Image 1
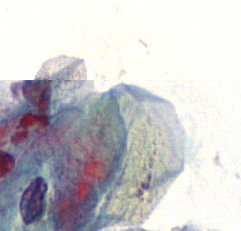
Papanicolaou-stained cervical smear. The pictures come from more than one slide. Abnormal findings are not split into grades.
Screening result: unsuitable for assessment
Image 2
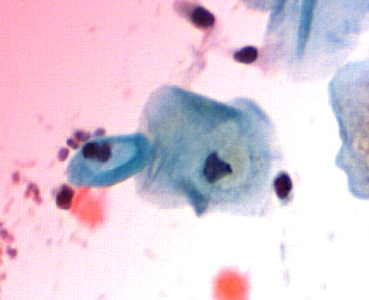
Screening result: normal cells (NILM)